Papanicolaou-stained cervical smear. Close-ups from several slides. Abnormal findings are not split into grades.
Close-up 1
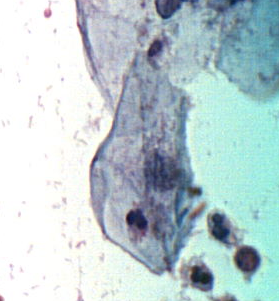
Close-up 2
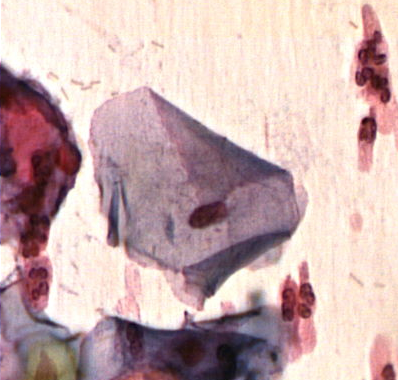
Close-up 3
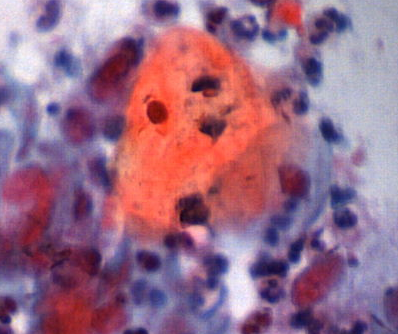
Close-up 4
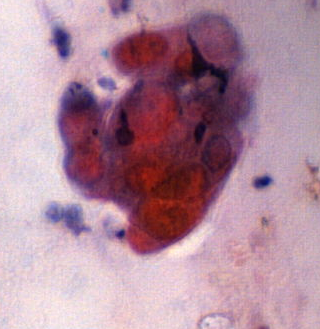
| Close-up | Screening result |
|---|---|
| 1 | negative for intraepithelial lesion or malignancy (NILM) |
| 2 | negative for intraepithelial lesion or malignancy (NILM) |
| 3 | unsuitable for assessment |
| 4 | epithelial cell abnormality |